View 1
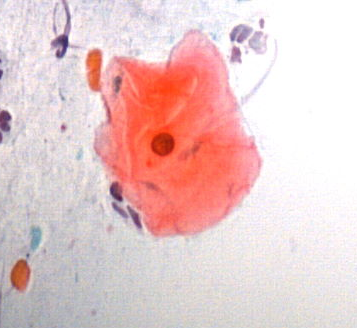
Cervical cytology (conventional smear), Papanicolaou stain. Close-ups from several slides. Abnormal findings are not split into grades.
Normal cells (NILM).
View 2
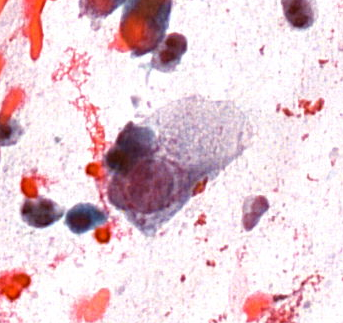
Interpretation: abnormal cells (epithelial cell abnormality).